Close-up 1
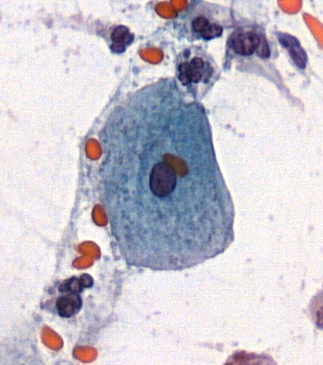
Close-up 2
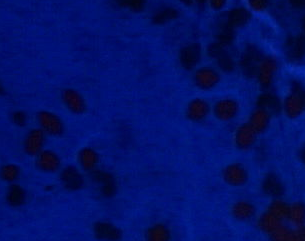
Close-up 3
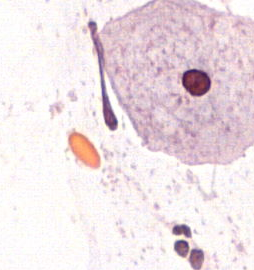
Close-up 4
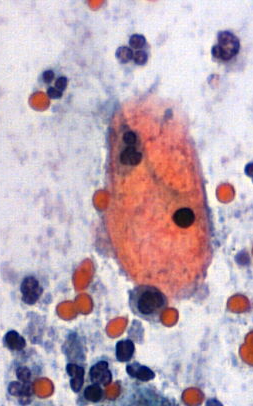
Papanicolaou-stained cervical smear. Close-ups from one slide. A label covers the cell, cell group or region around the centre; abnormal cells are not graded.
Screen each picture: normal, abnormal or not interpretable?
Close-up 1: negative for intraepithelial lesion or malignancy (NILM)
Close-up 2: unsuitable for assessment
Close-up 3: negative for intraepithelial lesion or malignancy (NILM)
Close-up 4: negative for intraepithelial lesion or malignancy (NILM)